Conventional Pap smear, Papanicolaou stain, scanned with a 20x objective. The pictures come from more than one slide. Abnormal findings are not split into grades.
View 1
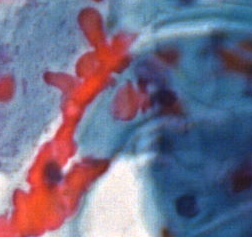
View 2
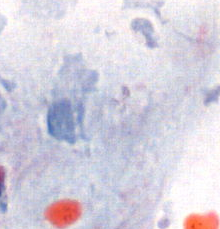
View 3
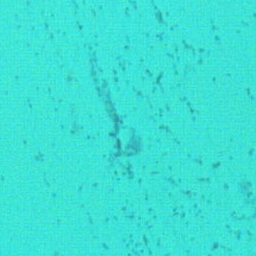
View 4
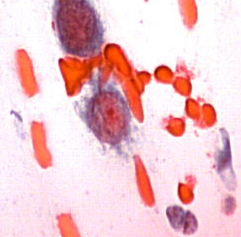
{"view_1": "not interpretable", "view_2": "not interpretable", "view_3": "not interpretable", "view_4": "not interpretable"}